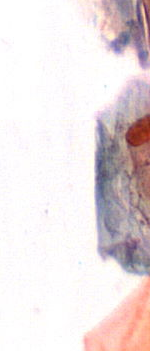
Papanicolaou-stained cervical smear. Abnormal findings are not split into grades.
Classified as not suitable for evaluation.